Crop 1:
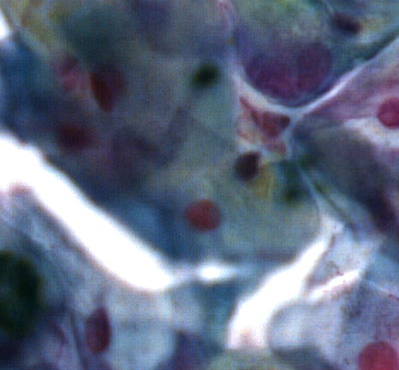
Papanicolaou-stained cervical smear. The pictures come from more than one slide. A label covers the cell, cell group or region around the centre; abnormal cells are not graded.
Screening result: not suitable for evaluation
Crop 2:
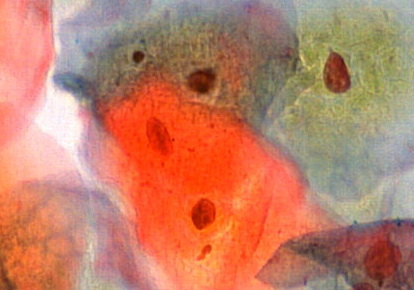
Screening result: normal, NILM
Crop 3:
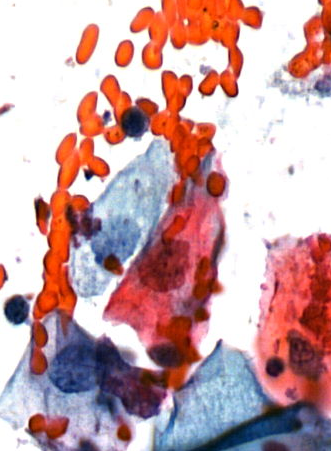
Screening result: abnormal epithelial cells
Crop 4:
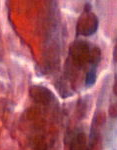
Screening result: not suitable for evaluation